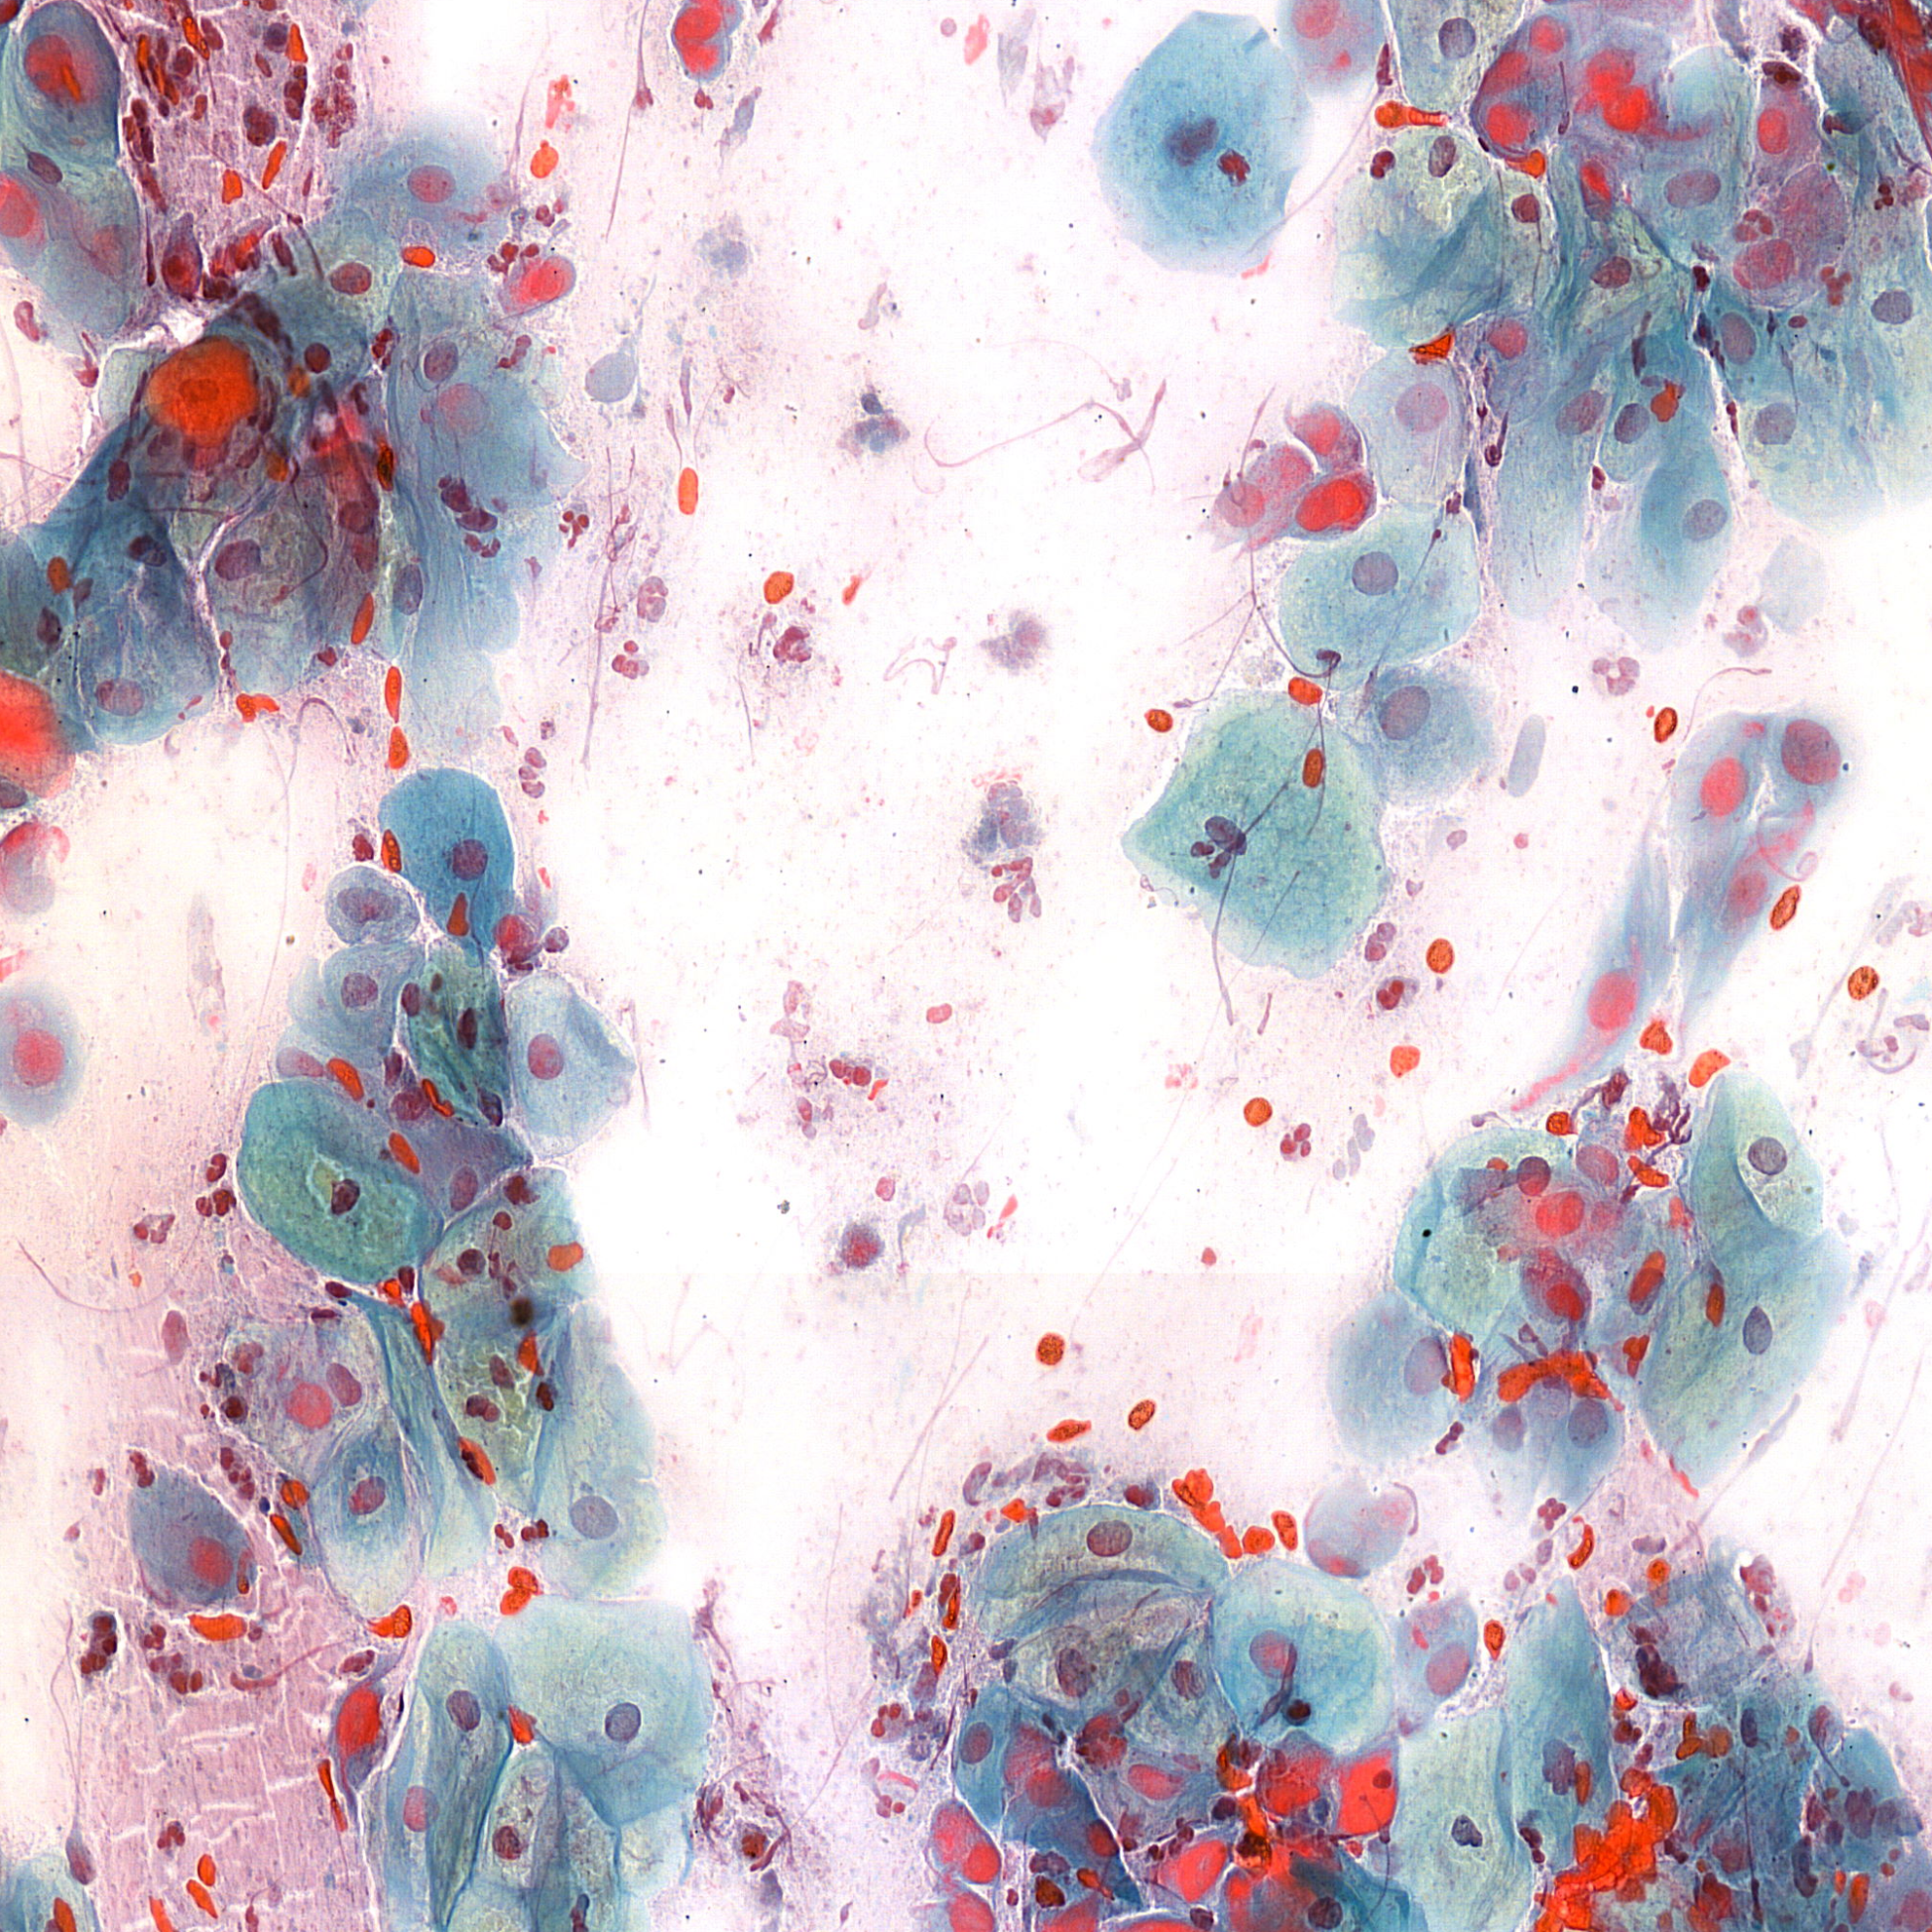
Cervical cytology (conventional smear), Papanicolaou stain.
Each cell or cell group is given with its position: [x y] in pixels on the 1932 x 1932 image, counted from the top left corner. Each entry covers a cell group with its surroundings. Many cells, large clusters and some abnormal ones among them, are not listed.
1. Normal cells (NILM): [596 1783]